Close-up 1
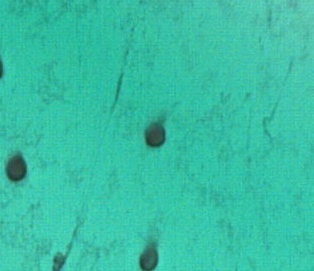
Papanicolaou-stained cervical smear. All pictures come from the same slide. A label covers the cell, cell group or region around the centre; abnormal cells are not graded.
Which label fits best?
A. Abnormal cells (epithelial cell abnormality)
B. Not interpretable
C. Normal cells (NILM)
B. Not interpretable
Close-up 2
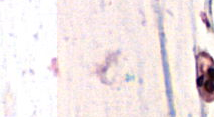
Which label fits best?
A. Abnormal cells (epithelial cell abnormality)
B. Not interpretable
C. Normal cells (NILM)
B. Not interpretable
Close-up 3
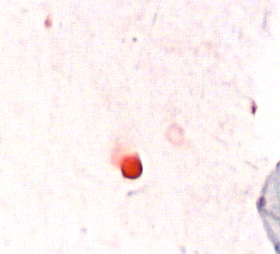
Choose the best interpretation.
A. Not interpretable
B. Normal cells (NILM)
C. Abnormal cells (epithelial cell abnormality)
A. Not interpretable